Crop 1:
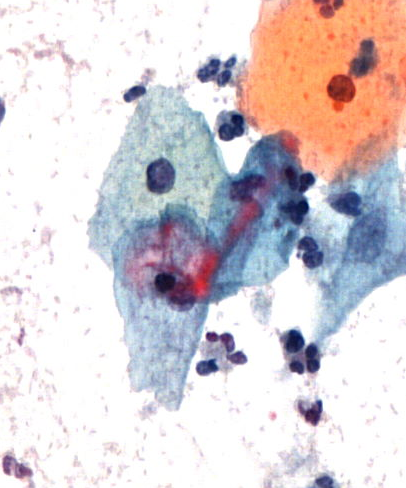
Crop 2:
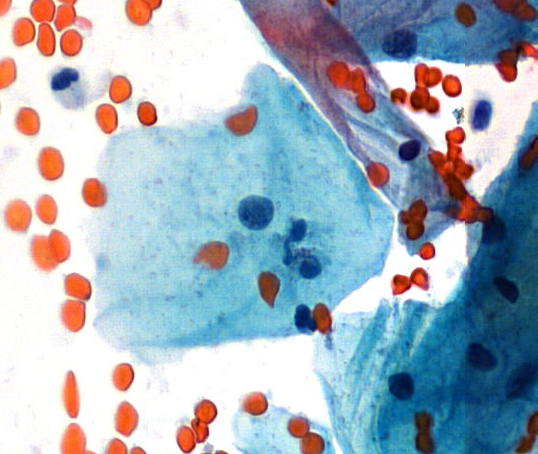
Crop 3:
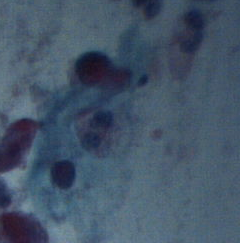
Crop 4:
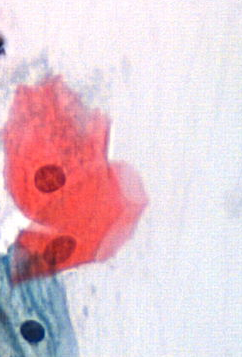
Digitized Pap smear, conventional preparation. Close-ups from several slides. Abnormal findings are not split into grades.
Crop 1: normal cells (NILM)
Crop 2: normal cells (NILM)
Crop 3: not interpretable
Crop 4: not interpretable